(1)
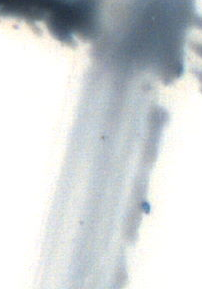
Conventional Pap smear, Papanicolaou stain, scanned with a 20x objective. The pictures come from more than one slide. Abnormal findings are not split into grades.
Screening result: not suitable for evaluation
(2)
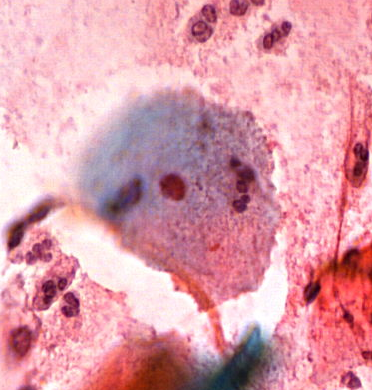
Screening result: normal cells (NILM)
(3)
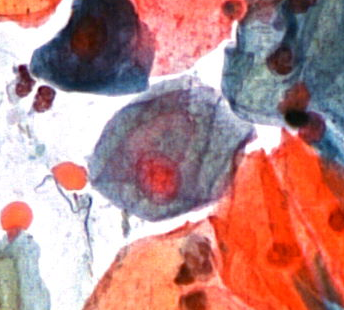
Screening result: abnormal epithelial cells